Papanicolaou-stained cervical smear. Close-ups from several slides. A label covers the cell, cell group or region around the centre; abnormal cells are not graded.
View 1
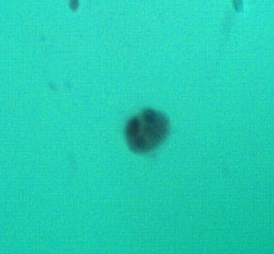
Interpretation: not interpretable.
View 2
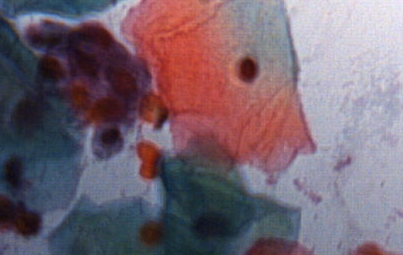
Interpretation: no epithelial abnormality (NILM).
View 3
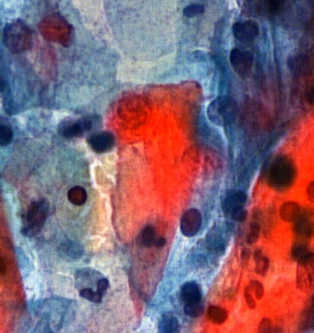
No epithelial abnormality (NILM).
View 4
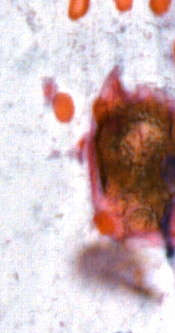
Read as not interpretable.
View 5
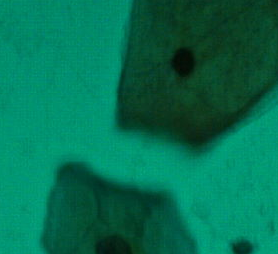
Read as not interpretable.